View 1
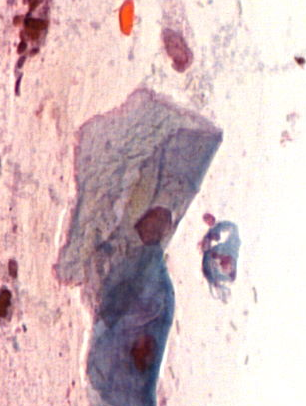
Cervical cytology (conventional smear), Papanicolaou stain.
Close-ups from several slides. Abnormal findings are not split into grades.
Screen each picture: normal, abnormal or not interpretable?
Read as normal cells (NILM).
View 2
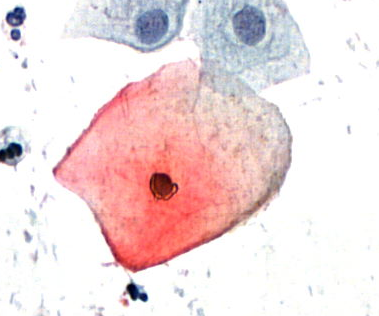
Interpretation: normal cells (NILM).
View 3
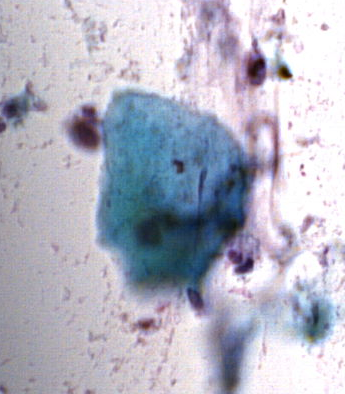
Classified as not interpretable.
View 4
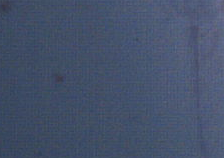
Not interpretable.
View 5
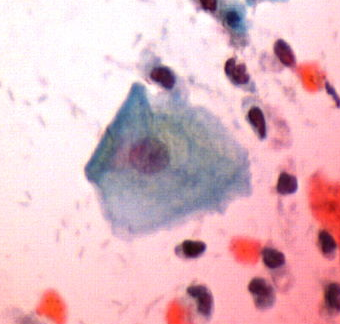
Interpretation: normal cells (NILM).
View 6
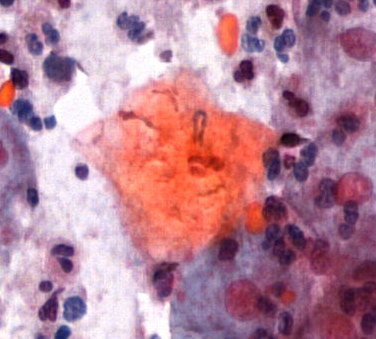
Seen here: normal cells (NILM).
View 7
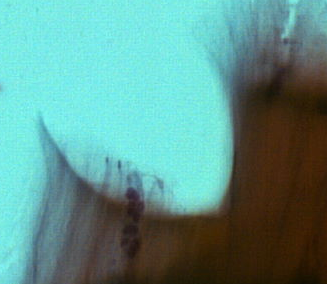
Seen here: not interpretable.
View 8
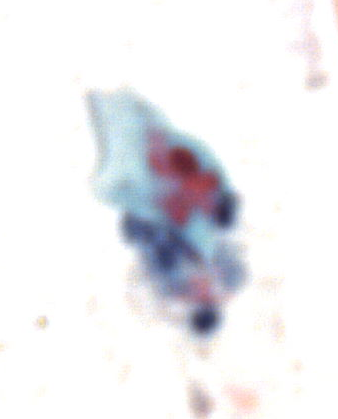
Classified as not interpretable.